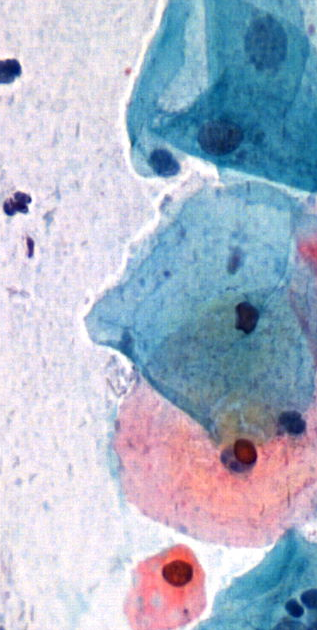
Papanicolaou-stained cervical smear.
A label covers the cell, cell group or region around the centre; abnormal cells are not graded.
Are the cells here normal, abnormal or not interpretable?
Seen here: normal cells (NILM).